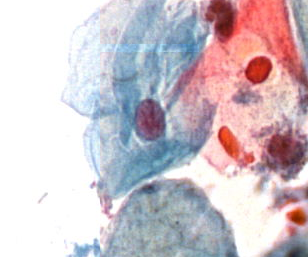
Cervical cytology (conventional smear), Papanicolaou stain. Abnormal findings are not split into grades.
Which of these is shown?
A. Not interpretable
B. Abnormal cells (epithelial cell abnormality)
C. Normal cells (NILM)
C. Normal cells (NILM)